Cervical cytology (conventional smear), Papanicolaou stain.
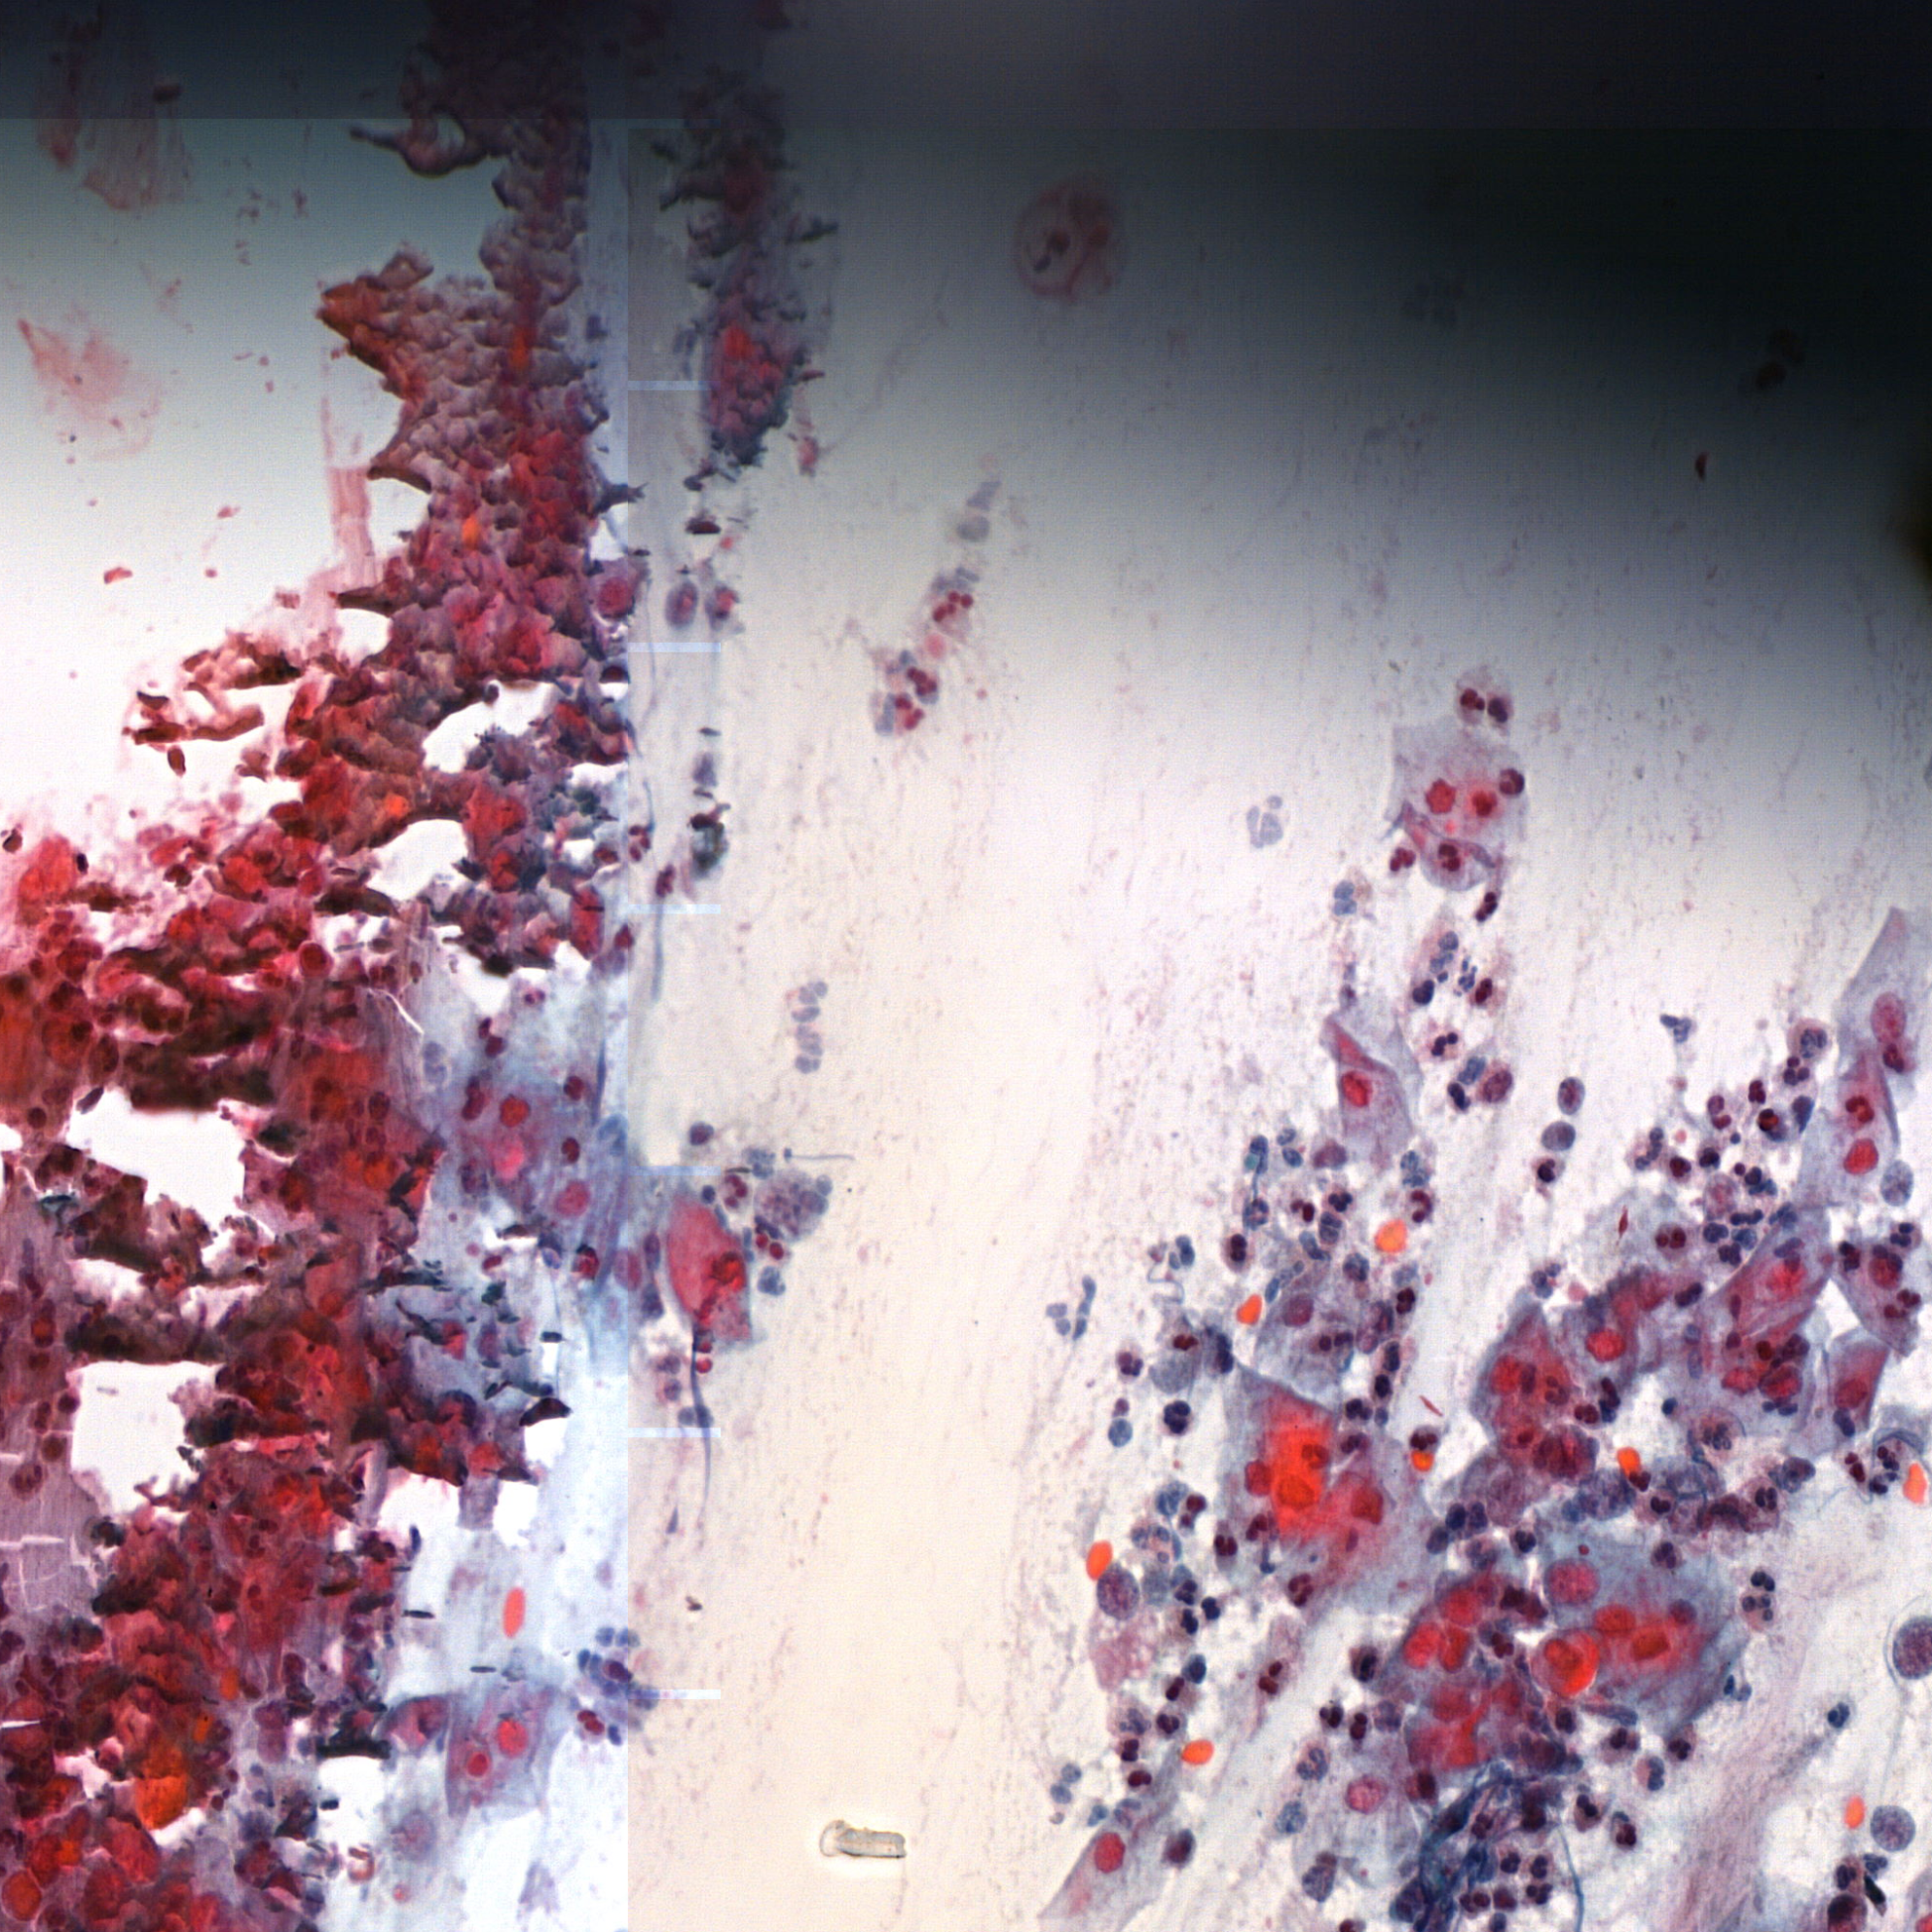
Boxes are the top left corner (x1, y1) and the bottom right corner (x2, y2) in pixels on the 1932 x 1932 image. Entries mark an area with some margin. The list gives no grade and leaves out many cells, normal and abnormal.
1. Not suitable for evaluation: x1=274, y1=146, x2=502, y2=356
2. No epithelial abnormality (NILM): x1=1312, y1=607, x2=1617, y2=986